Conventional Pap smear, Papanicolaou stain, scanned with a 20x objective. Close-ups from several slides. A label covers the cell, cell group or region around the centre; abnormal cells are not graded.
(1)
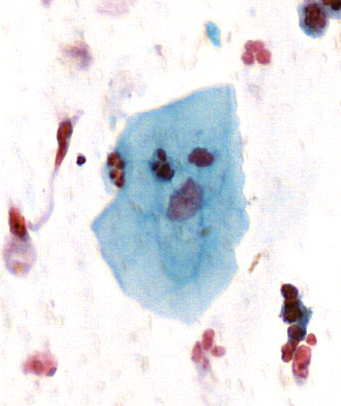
Screening result: negative for intraepithelial lesion or malignancy (NILM)
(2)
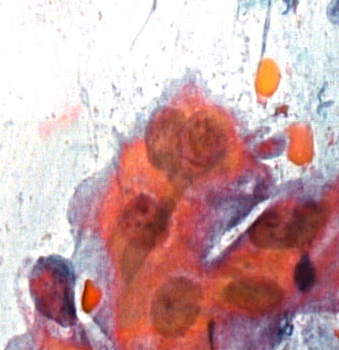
Screening result: epithelial cell abnormality
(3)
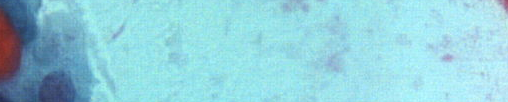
Screening result: not interpretable